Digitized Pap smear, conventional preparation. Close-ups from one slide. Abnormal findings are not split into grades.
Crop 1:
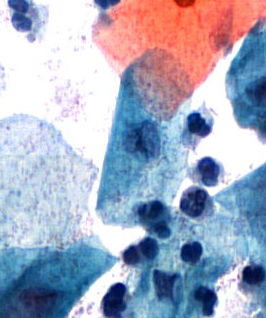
Screening result: normal, NILM
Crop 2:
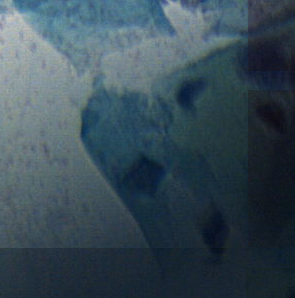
Screening result: normal, NILM
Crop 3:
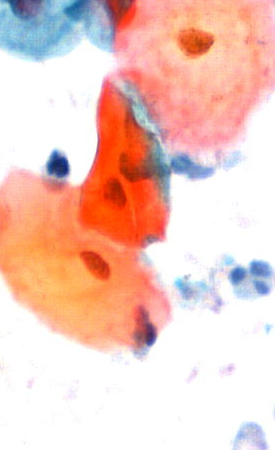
Screening result: normal, NILM